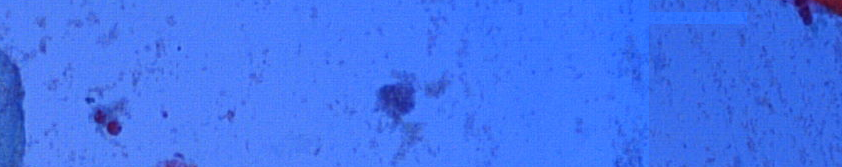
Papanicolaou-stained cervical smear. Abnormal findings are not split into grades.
{"screening_result": "not interpretable"}